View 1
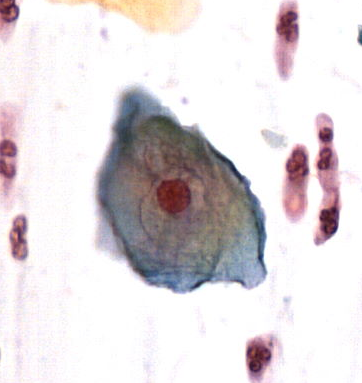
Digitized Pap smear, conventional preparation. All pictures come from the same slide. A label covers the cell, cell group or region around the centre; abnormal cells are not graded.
{"screening_result": "normal cells (NILM)"}
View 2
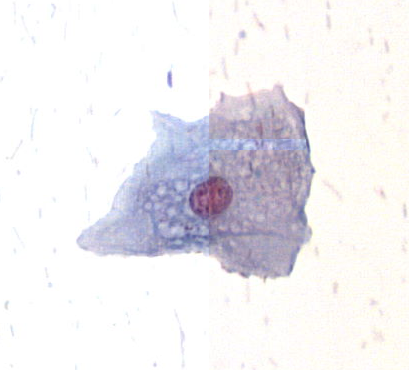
{"screening_result": "normal cells (NILM)"}
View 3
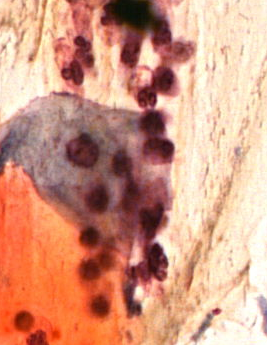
{"screening_result": "normal cells (NILM)"}
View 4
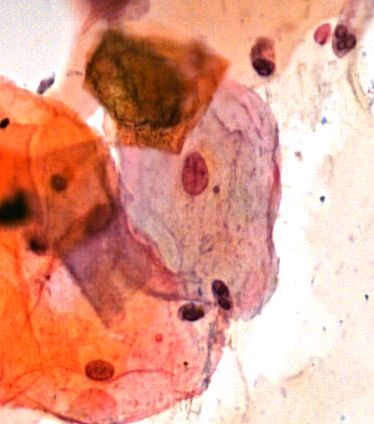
{"screening_result": "normal cells (NILM)"}
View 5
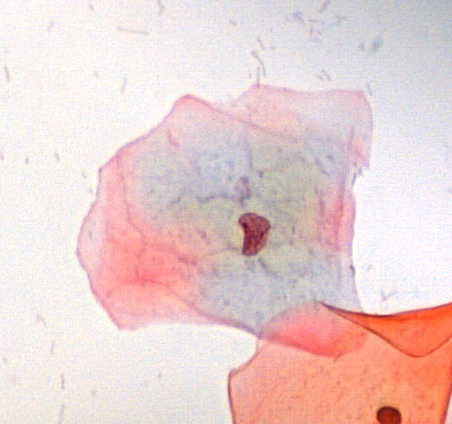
{"screening_result": "normal cells (NILM)"}